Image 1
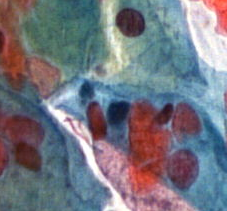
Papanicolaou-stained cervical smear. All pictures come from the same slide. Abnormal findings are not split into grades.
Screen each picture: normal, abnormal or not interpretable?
Interpretation: no epithelial abnormality (NILM).
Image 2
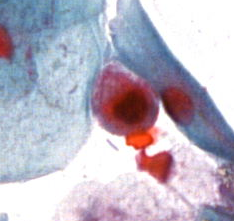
No epithelial abnormality (NILM).
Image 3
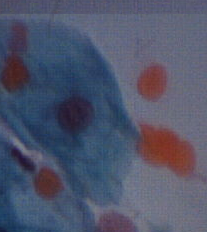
Read as no epithelial abnormality (NILM).
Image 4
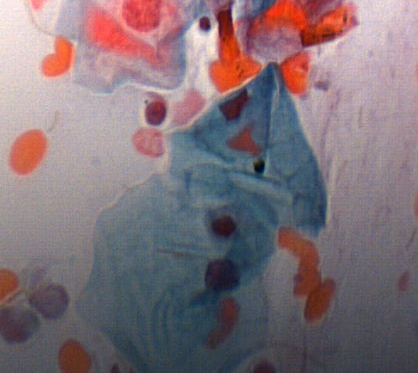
Classified as no epithelial abnormality (NILM).
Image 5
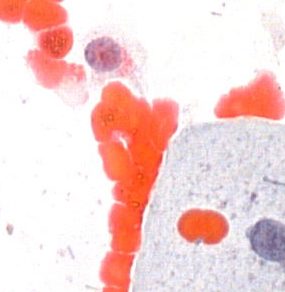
Interpretation: no epithelial abnormality (NILM).
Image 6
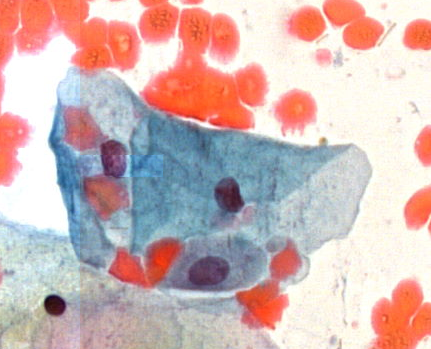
Classified as no epithelial abnormality (NILM).
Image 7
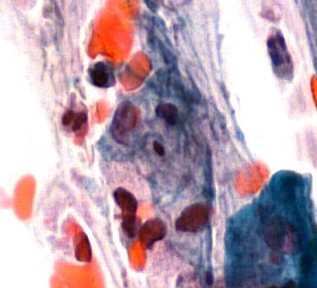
Classified as no epithelial abnormality (NILM).
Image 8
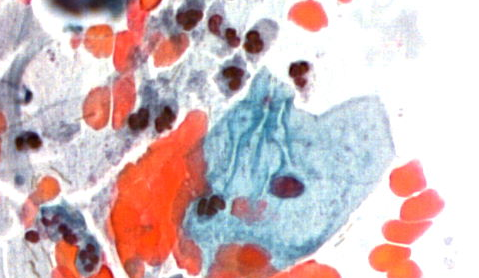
Interpretation: no epithelial abnormality (NILM).